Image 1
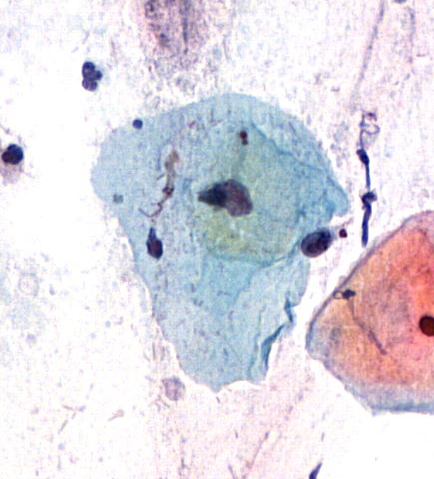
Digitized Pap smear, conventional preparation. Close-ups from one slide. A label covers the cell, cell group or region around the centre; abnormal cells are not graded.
Interpretation: no epithelial abnormality (NILM).
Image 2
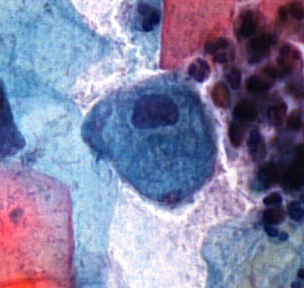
Seen here: abnormal cells (epithelial cell abnormality).
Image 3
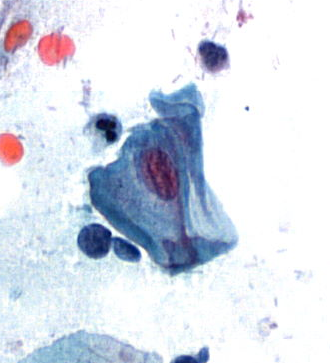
Read as no epithelial abnormality (NILM).
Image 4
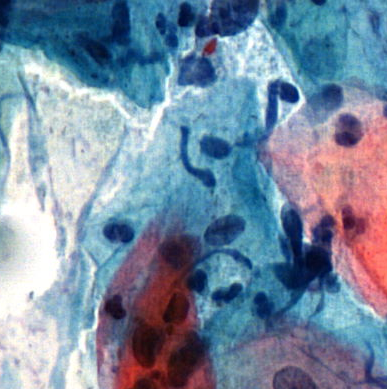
Classified as no epithelial abnormality (NILM).
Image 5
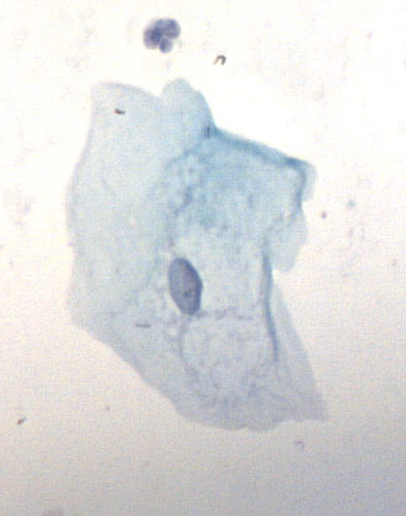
No epithelial abnormality (NILM).